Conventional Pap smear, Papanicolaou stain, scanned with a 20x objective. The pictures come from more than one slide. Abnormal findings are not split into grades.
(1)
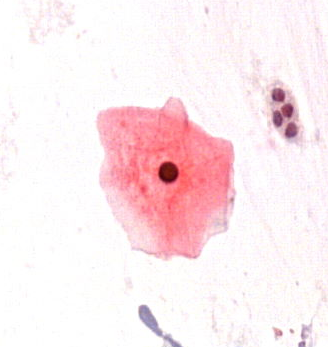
Screening result: no epithelial abnormality (NILM)
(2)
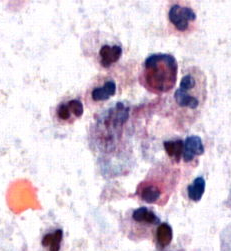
Screening result: not suitable for evaluation
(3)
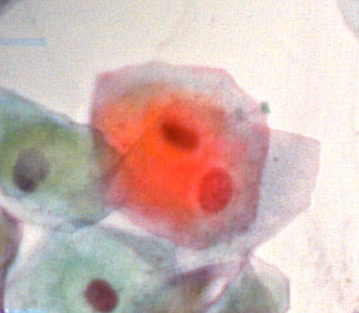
Screening result: no epithelial abnormality (NILM)
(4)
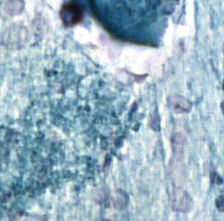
Screening result: not suitable for evaluation
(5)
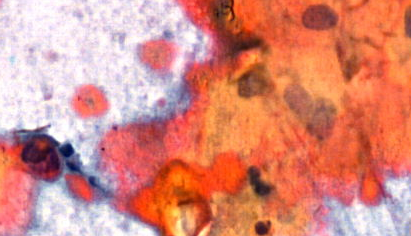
Screening result: abnormal epithelial cells